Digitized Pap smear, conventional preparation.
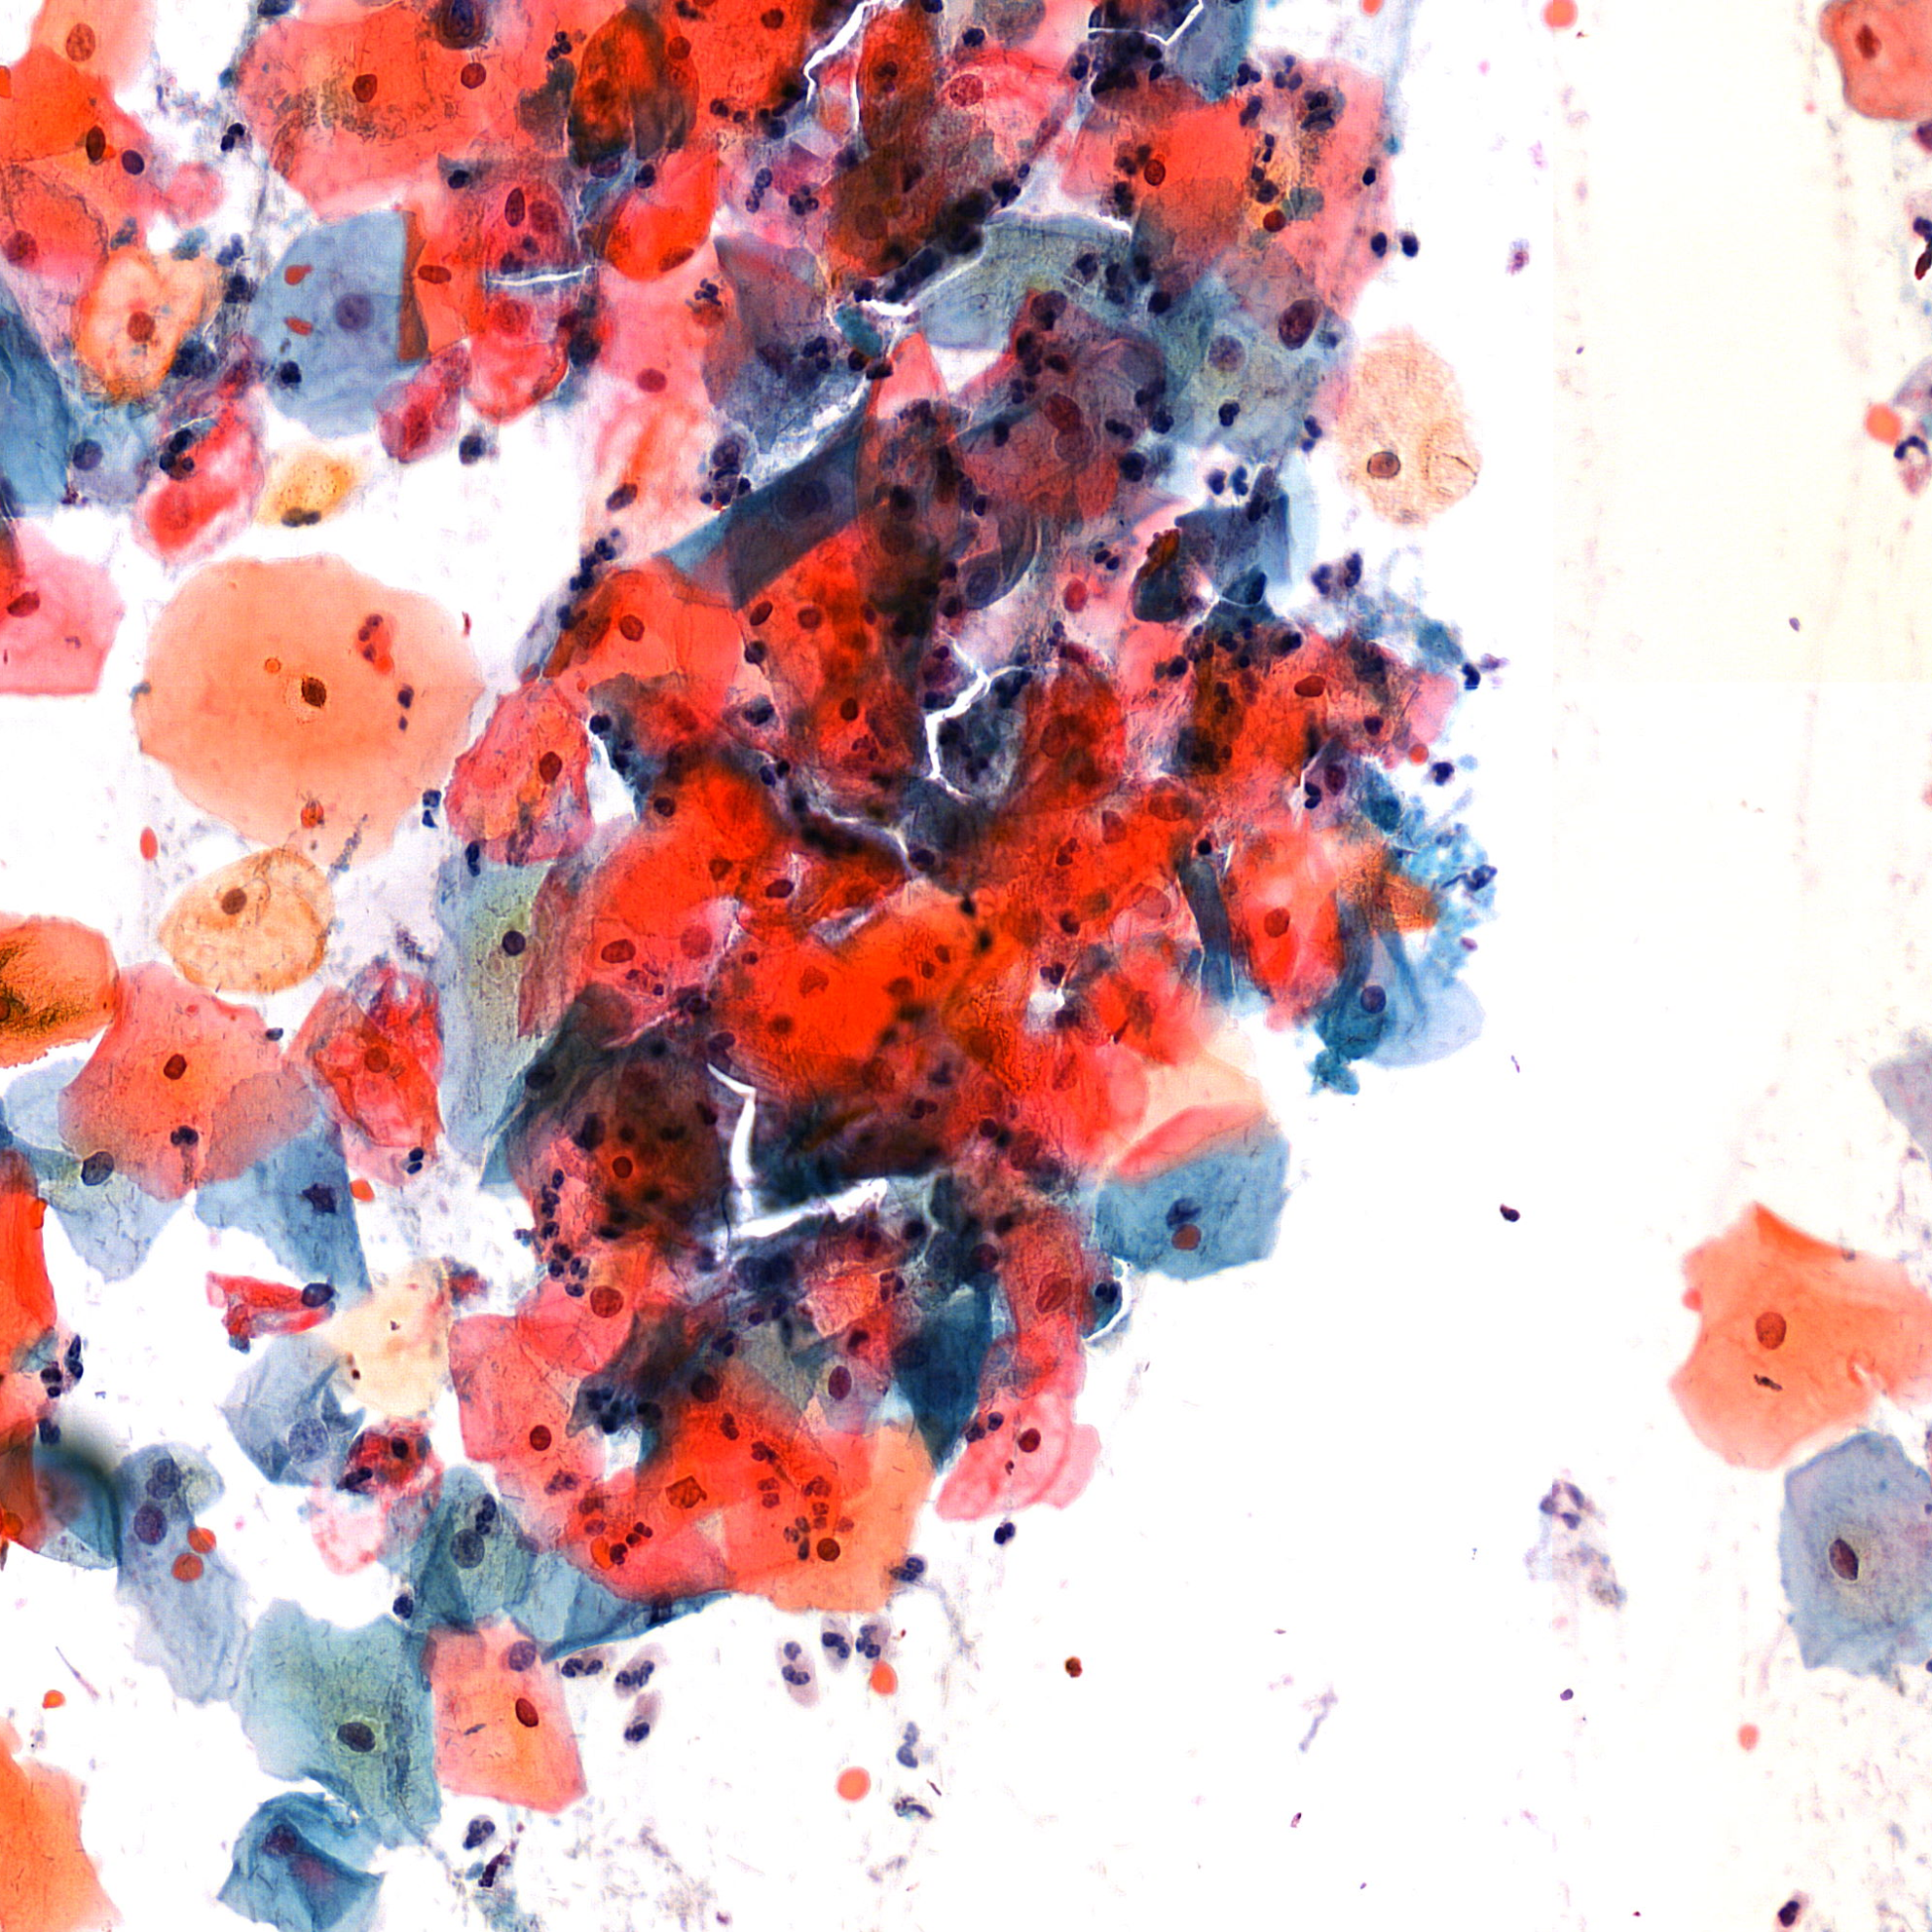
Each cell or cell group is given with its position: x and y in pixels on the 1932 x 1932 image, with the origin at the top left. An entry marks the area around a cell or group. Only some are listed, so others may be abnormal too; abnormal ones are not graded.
Normal cells (NILM) at x=46, y=406
Normal cells (NILM) at x=1387, y=688
Normal cells (NILM) at x=1390, y=982
Abnormal cells (epithelial cell abnormality) at x=296, y=1411
Normal cells (NILM) at x=1853, y=1554